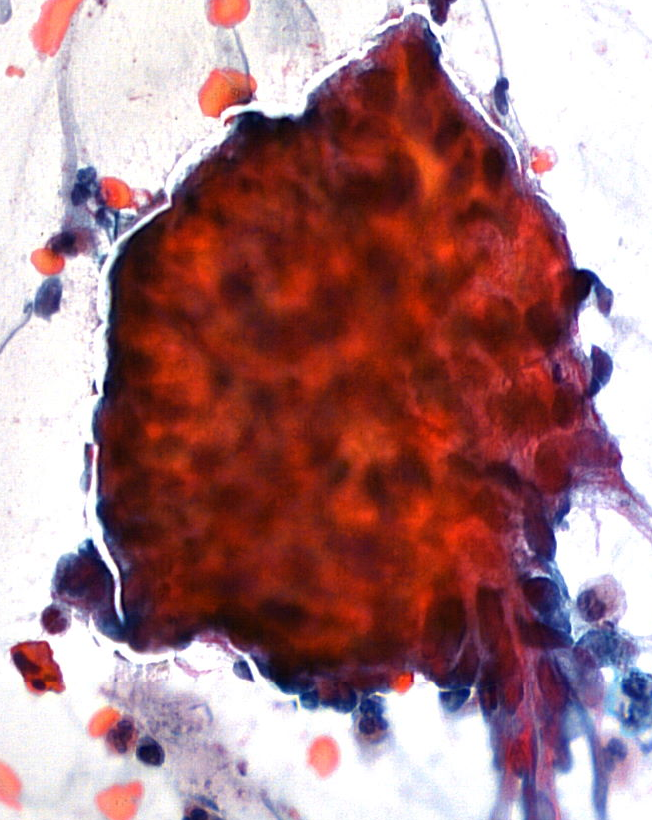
Papanicolaou-stained cervical smear.
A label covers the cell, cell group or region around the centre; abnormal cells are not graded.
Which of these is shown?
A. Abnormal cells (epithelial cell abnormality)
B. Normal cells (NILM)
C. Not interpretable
A. Abnormal cells (epithelial cell abnormality)